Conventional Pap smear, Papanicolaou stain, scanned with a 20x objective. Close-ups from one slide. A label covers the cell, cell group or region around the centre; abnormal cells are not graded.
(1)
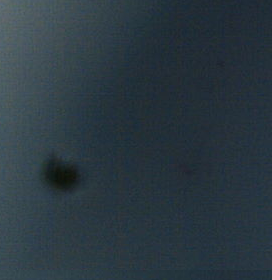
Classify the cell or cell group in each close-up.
Not interpretable.
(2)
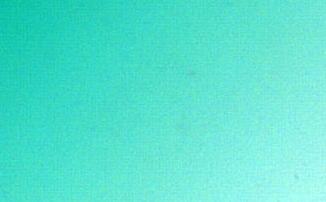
Seen here: not interpretable.
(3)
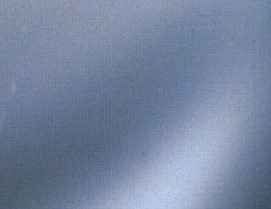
Seen here: not interpretable.
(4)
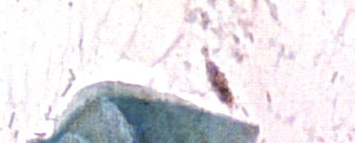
Read as not interpretable.